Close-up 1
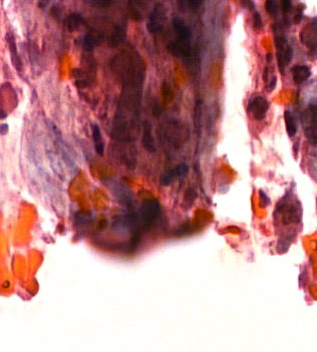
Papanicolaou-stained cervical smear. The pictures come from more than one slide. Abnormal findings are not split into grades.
Interpretation: not suitable for evaluation.
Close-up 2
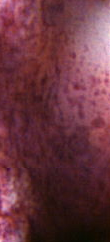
Read as not suitable for evaluation.
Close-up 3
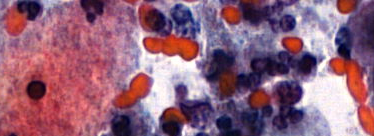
Seen here: not suitable for evaluation.